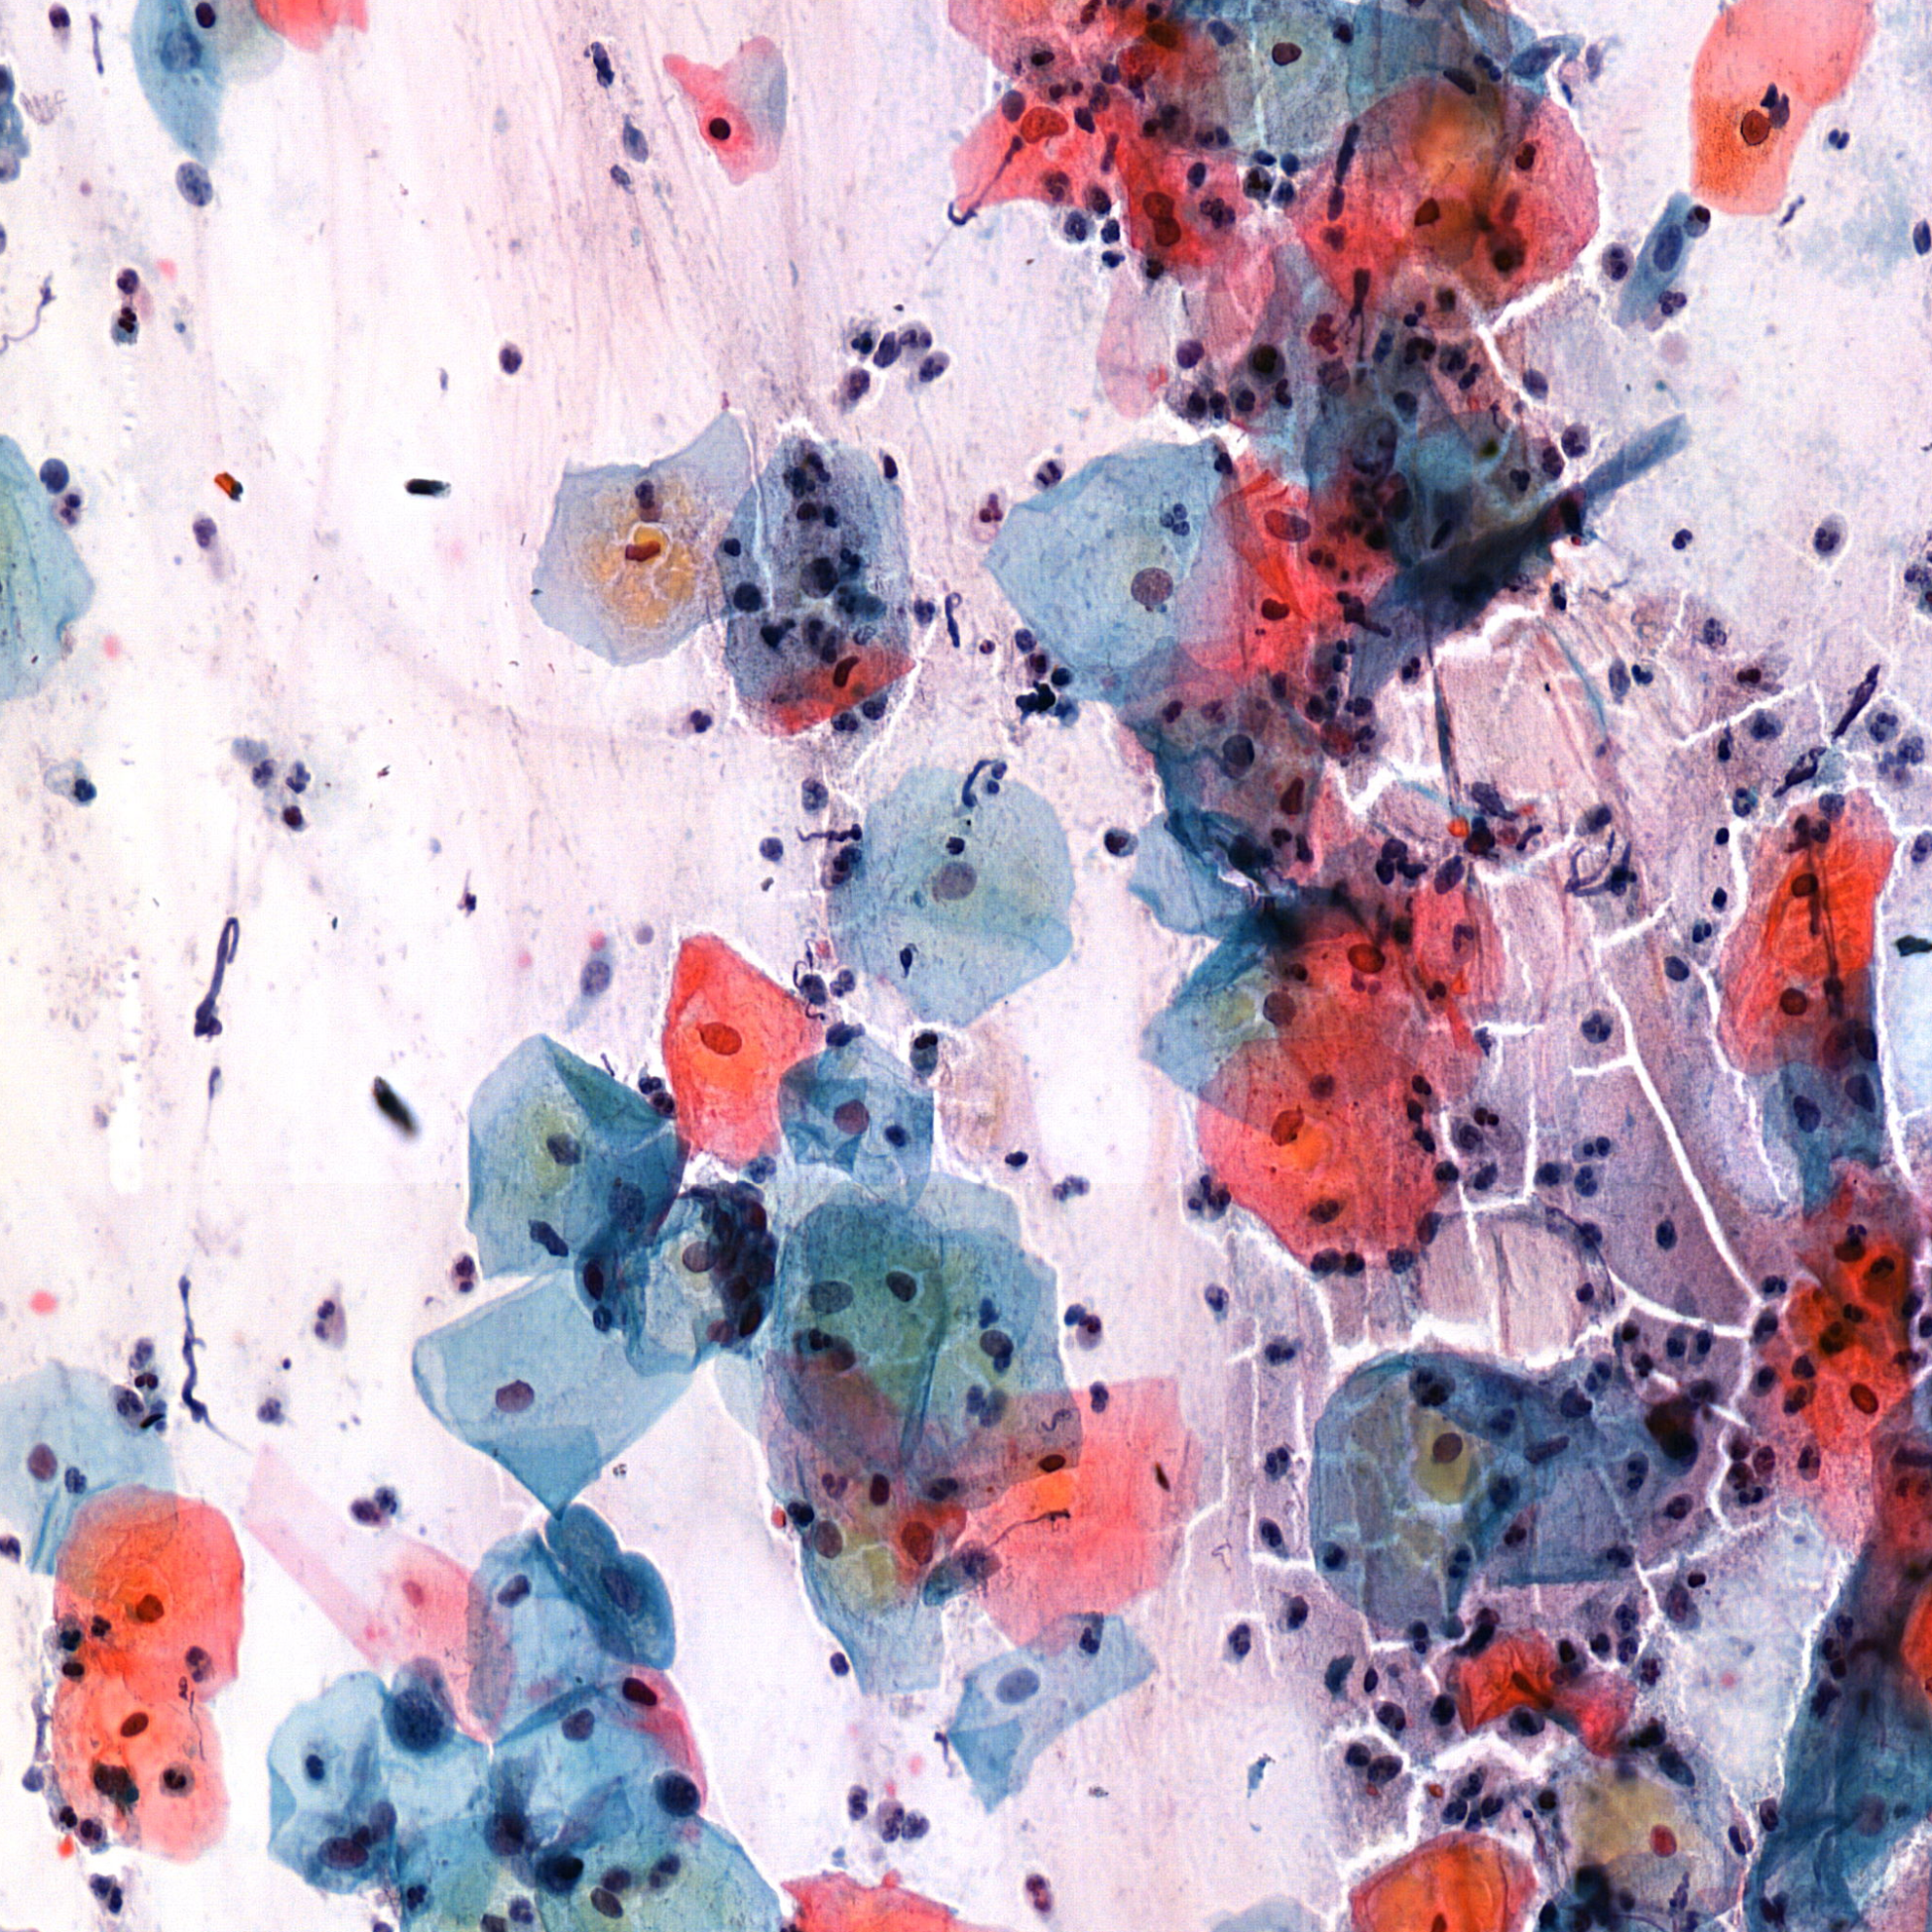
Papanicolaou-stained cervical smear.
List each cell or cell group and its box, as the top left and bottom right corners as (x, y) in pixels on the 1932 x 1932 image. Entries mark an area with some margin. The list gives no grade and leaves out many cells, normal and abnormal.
Epithelial cell abnormality: (180, 1586), (607, 1932)
Unsuitable for assessment: (40, 0), (363, 243)